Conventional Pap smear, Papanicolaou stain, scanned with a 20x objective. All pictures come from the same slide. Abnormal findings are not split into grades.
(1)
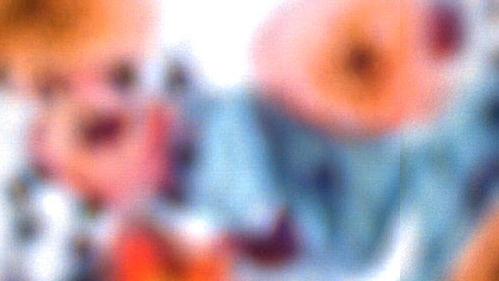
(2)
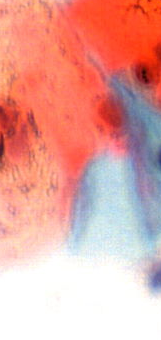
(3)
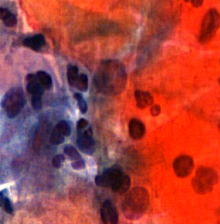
Image 1: unsuitable for assessment
Image 2: unsuitable for assessment
Image 3: unsuitable for assessment